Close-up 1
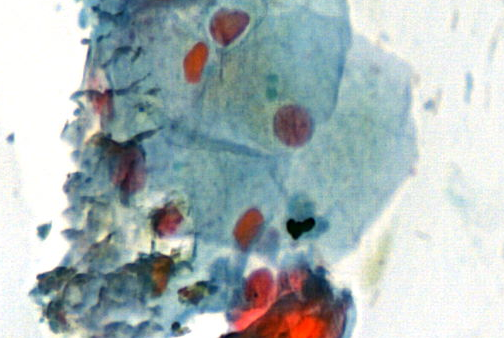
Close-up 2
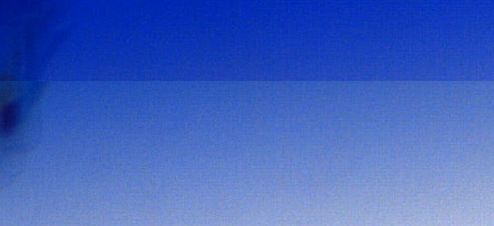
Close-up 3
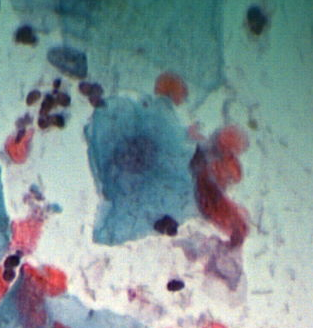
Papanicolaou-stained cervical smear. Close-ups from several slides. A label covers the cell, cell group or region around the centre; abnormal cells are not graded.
Close-up 1: no epithelial abnormality (NILM)
Close-up 2: not interpretable
Close-up 3: no epithelial abnormality (NILM)